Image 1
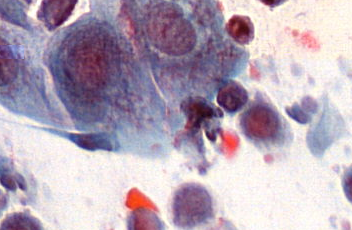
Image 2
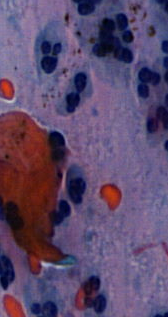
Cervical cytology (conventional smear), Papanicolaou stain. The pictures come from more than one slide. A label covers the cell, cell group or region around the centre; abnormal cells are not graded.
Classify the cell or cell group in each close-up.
Image 1: epithelial cell abnormality
Image 2: not suitable for evaluation